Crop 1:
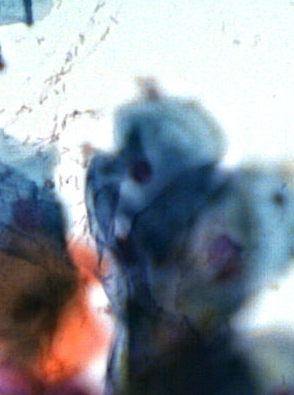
Cervical cytology (conventional smear), Papanicolaou stain.
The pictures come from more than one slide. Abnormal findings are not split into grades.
Screening result: not suitable for evaluation
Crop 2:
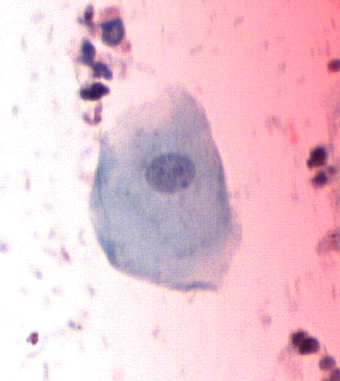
Screening result: normal cells (NILM)
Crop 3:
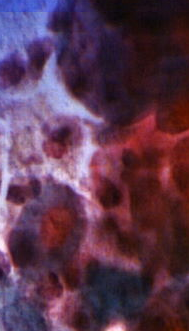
Screening result: not suitable for evaluation
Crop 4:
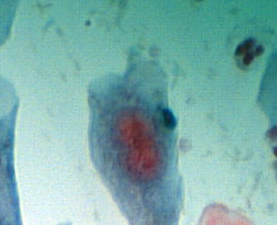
Screening result: abnormal epithelial cells
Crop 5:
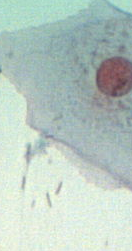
Screening result: normal cells (NILM)